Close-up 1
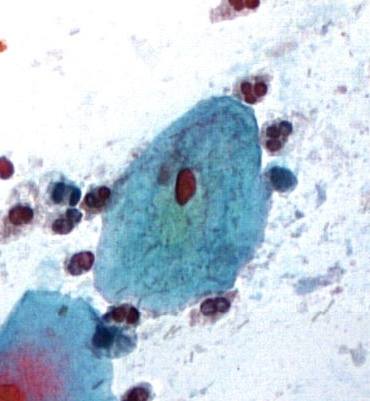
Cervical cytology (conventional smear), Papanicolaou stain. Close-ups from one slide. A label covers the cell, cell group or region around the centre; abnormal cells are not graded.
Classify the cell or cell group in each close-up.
Classified as normal cells (NILM).
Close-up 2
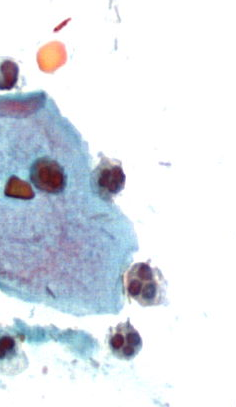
Normal cells (NILM).
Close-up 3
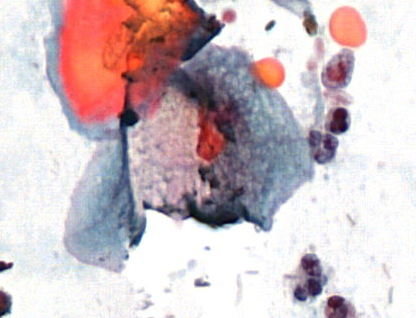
Read as normal cells (NILM).
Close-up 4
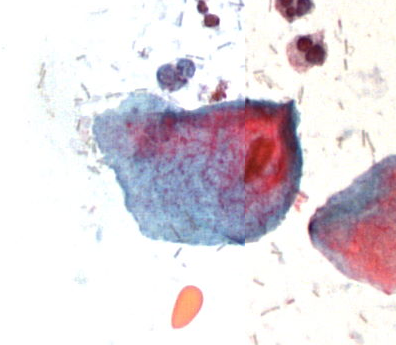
Classified as normal cells (NILM).
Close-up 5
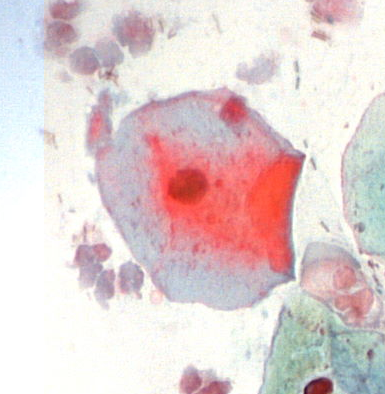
Read as normal cells (NILM).
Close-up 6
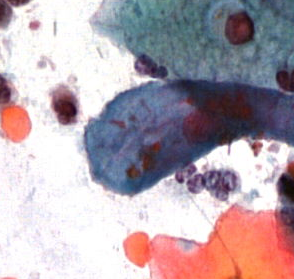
Classified as normal cells (NILM).
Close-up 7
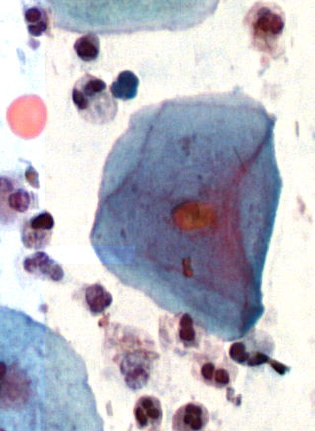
Normal cells (NILM).
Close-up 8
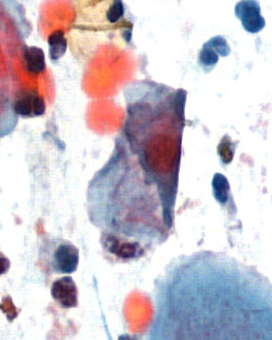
Seen here: normal cells (NILM).